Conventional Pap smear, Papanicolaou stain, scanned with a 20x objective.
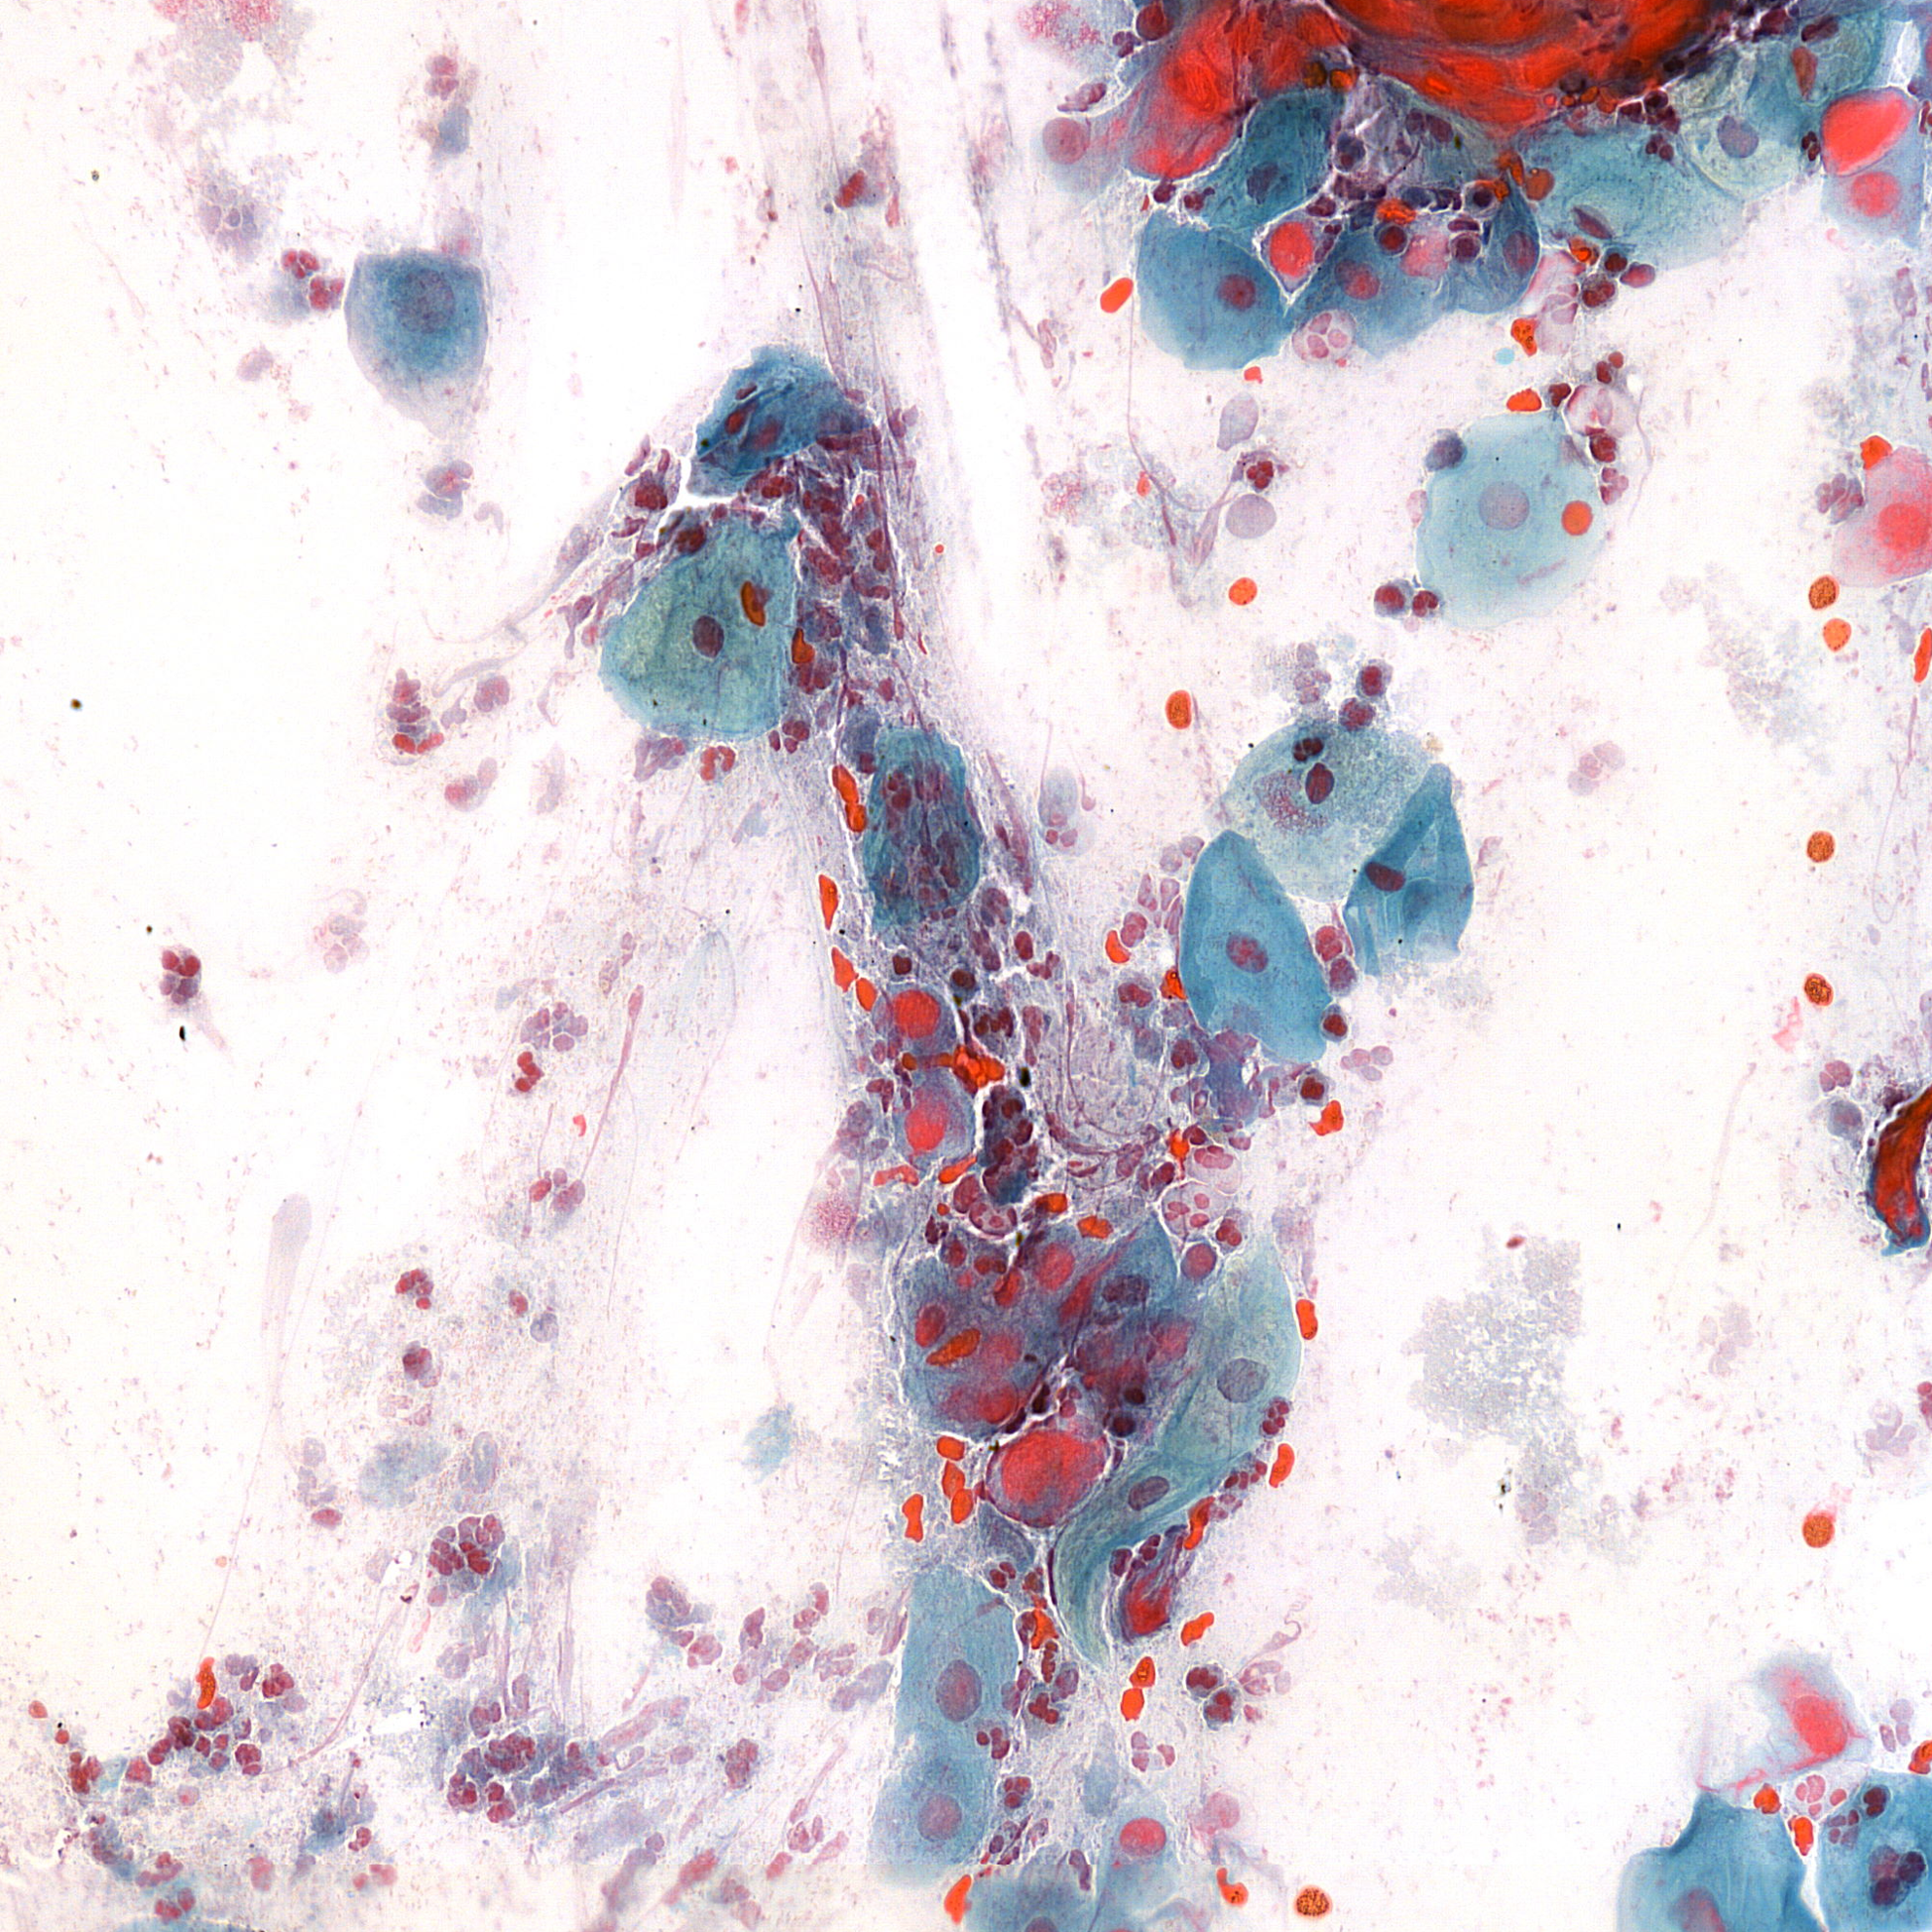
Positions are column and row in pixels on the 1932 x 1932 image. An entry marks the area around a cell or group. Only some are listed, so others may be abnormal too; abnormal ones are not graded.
Abnormal epithelial cells: column 418, row 311; column 950, row 1686
Normal, NILM: column 705, row 636; column 1257, row 946